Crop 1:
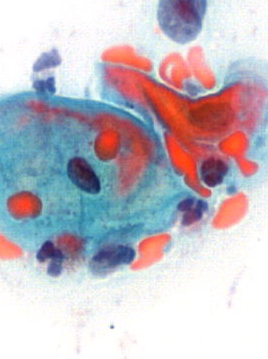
Digitized Pap smear, conventional preparation.
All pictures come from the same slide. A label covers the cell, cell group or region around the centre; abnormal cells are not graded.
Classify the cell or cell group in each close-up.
Classified as normal cells (NILM).
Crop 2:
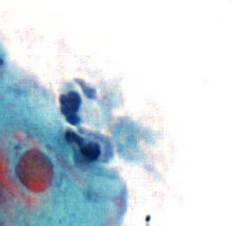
Seen here: normal cells (NILM).
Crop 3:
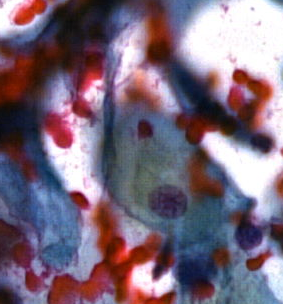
Read as normal cells (NILM).
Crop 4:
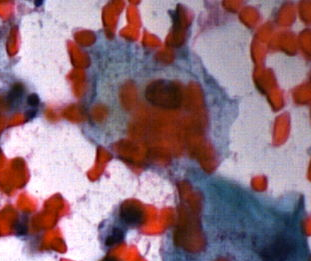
Normal cells (NILM).
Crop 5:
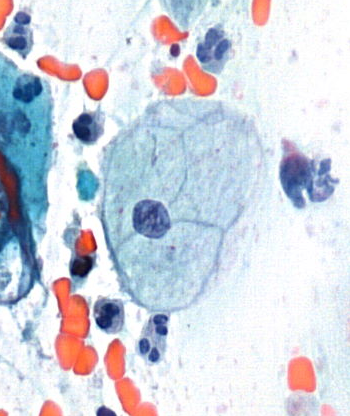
Seen here: normal cells (NILM).
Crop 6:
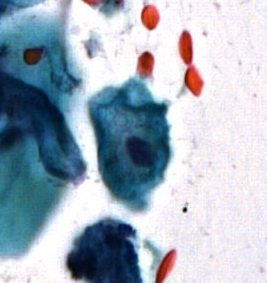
Normal cells (NILM).